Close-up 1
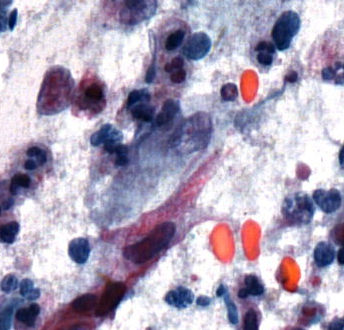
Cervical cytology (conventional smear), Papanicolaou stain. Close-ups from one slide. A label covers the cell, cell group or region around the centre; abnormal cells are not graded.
Seen here: abnormal epithelial cells.
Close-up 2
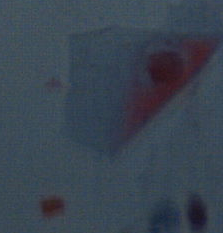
Read as not interpretable.
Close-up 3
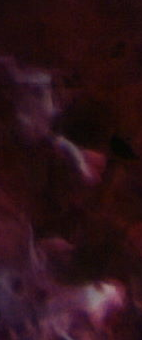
Interpretation: not interpretable.
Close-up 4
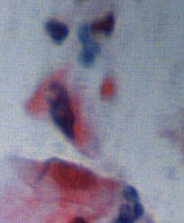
Classified as not interpretable.
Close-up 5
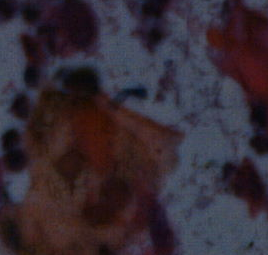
Not interpretable.
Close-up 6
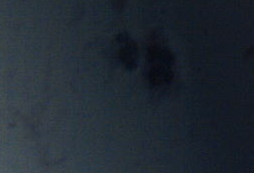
Seen here: not interpretable.
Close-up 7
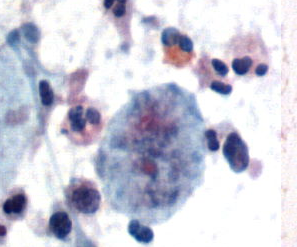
Not interpretable.
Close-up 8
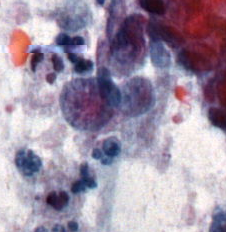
Interpretation: not interpretable.